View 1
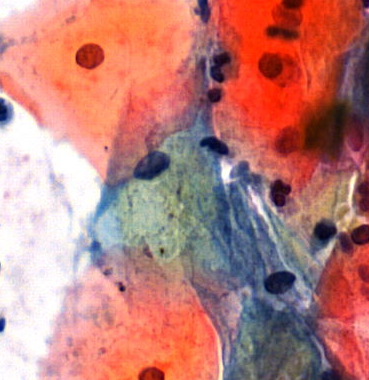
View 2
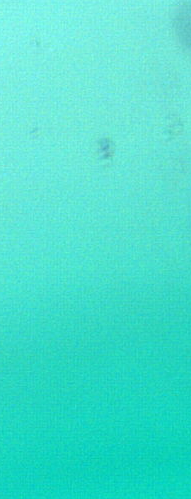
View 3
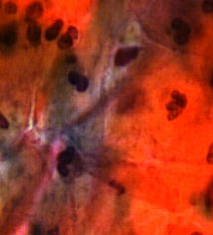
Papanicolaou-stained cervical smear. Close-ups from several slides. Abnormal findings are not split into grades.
View 1: normal, NILM
View 2: not interpretable
View 3: not interpretable